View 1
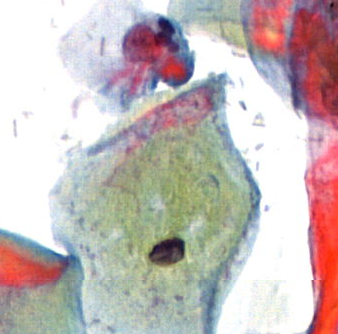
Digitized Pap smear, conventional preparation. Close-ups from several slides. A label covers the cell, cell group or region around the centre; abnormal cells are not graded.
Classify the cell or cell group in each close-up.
No epithelial abnormality (NILM).
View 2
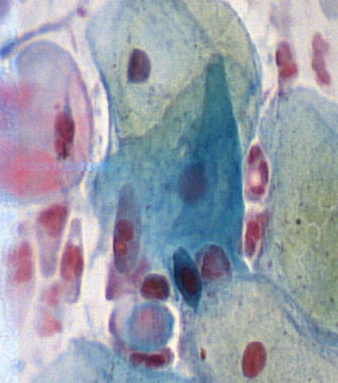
No epithelial abnormality (NILM).
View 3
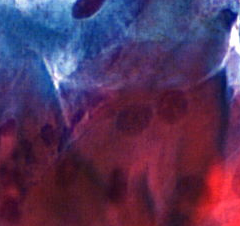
No epithelial abnormality (NILM).
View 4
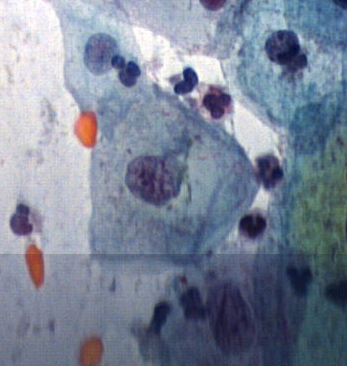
Seen here: abnormal epithelial cells.
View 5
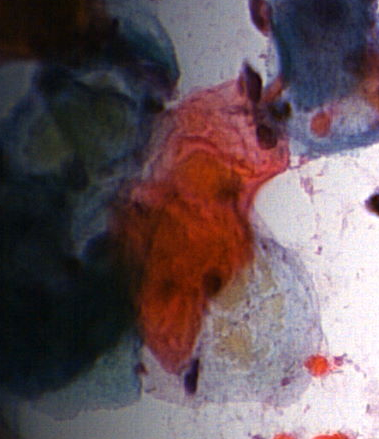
Read as no epithelial abnormality (NILM).